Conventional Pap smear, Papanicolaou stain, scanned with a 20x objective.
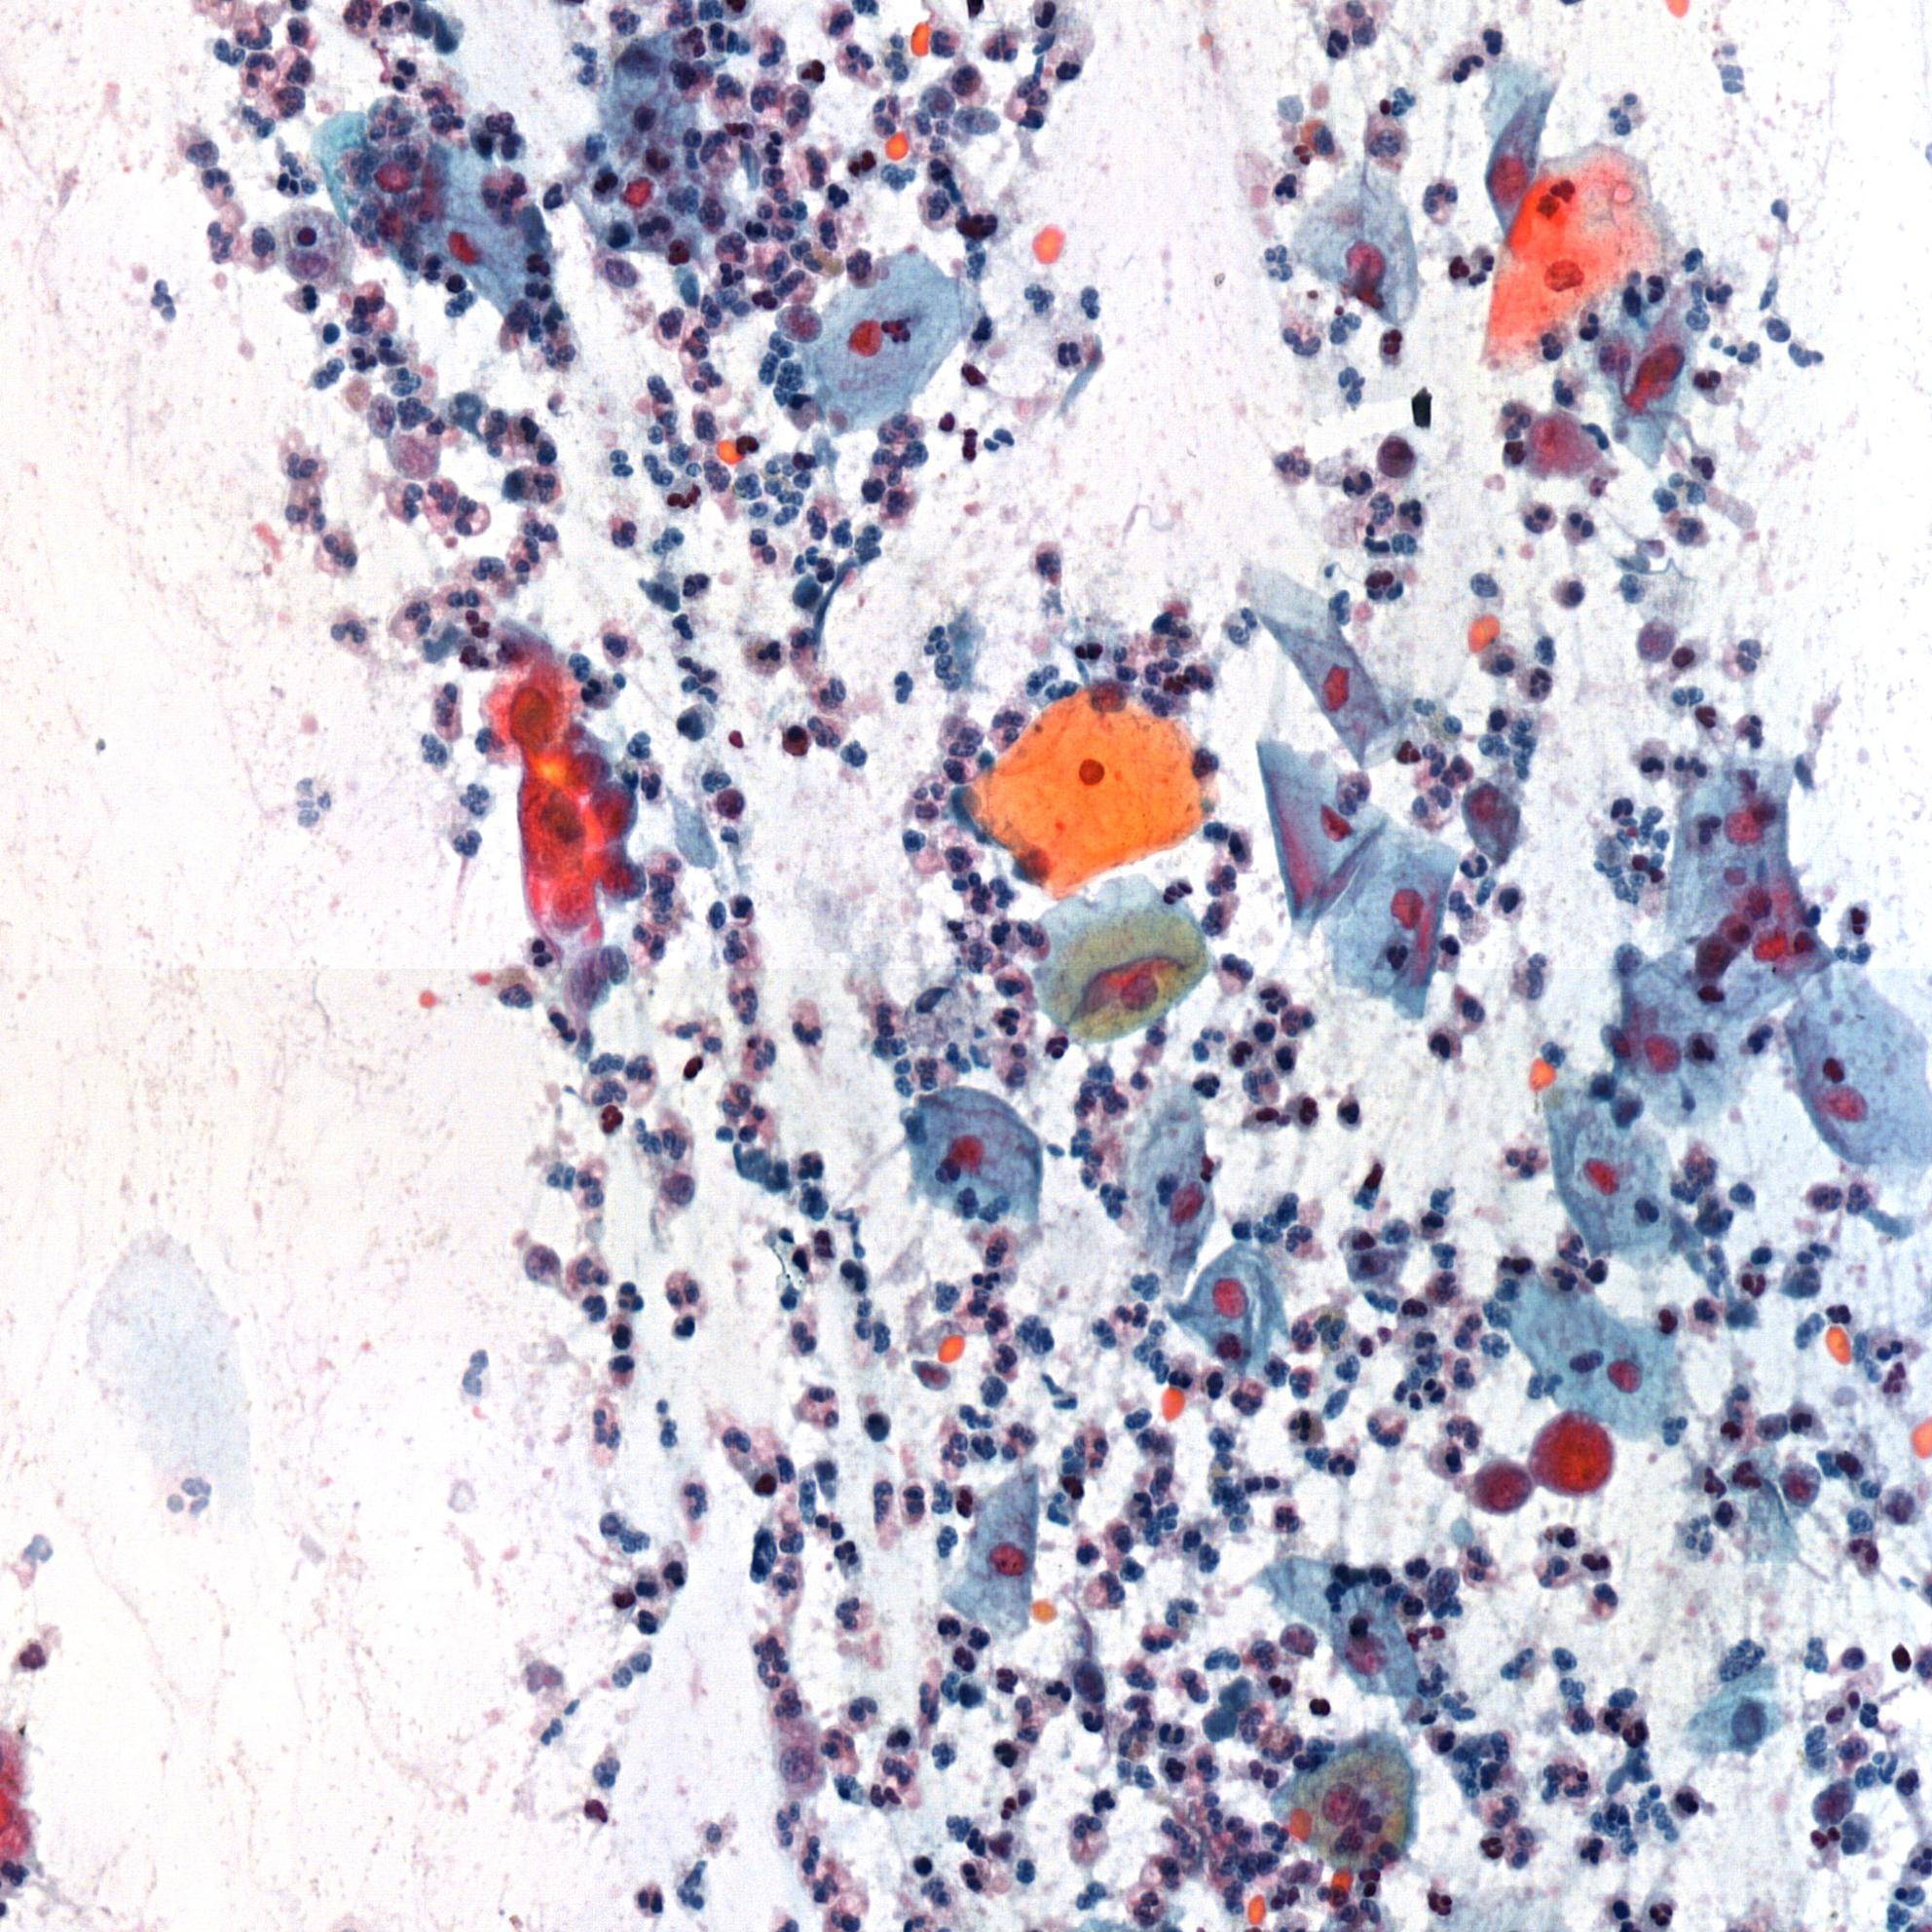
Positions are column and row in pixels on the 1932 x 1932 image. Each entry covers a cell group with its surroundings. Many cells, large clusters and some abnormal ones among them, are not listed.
1. Not interpretable: column 868, row 341
2. Normal cells (NILM): column 1094, row 784
3. Abnormal epithelial cells: column 572, row 856
4. Not interpretable: column 1651, row 868
5. Not interpretable: column 1367, row 920
6. Not interpretable: column 1674, row 1003
7. Normal cells (NILM): column 1843, row 1097
8. Not interpretable: column 992, row 1565
9. Not interpretable: column 1344, row 1630
10. Not interpretable: column 13, row 1806
11. Normal cells (NILM): column 1356, row 1812